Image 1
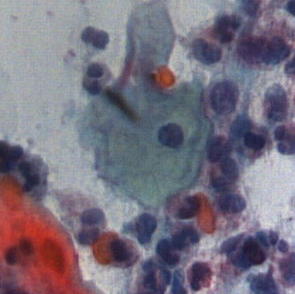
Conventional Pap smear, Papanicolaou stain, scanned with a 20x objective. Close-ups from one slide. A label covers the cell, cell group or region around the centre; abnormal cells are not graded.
Read as normal, NILM.
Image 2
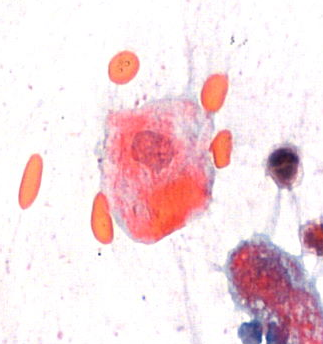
Classified as epithelial cell abnormality.
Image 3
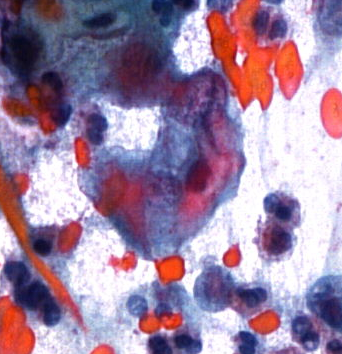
Classified as epithelial cell abnormality.
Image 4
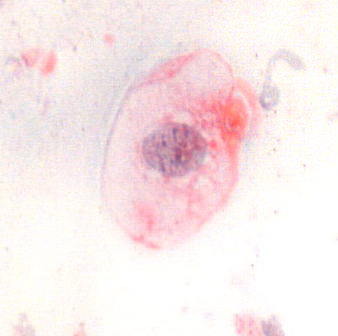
Interpretation: epithelial cell abnormality.
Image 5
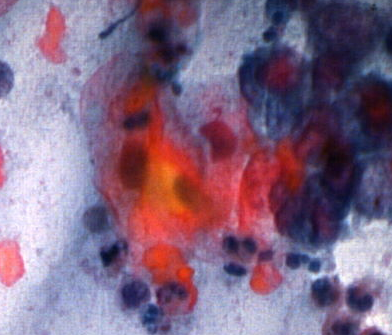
Read as epithelial cell abnormality.